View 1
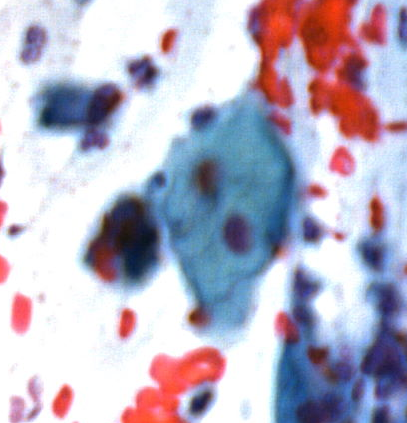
Conventional Pap smear, Papanicolaou stain, scanned with a 20x objective.
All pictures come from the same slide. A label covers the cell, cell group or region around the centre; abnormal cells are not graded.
Screening result: unsuitable for assessment
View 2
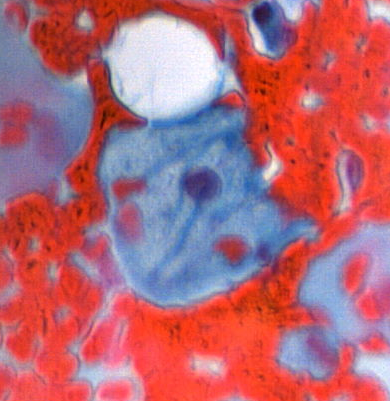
Screening result: unsuitable for assessment
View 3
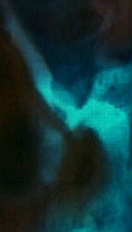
Screening result: unsuitable for assessment
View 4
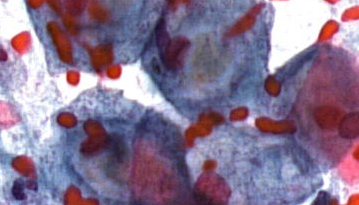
Screening result: unsuitable for assessment
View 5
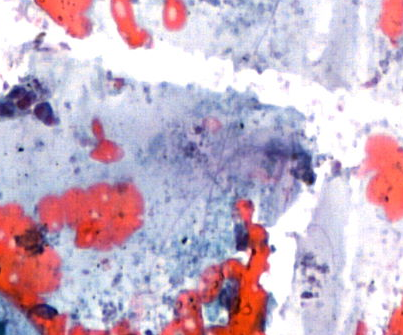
Screening result: unsuitable for assessment